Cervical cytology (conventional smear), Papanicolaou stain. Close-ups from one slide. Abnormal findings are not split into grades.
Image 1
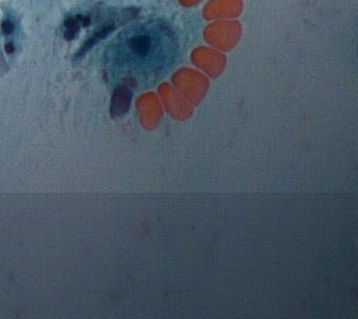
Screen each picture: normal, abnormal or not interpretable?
Read as no epithelial abnormality (NILM).
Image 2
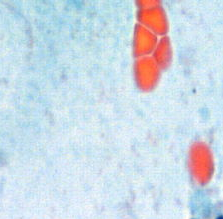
Read as not interpretable.